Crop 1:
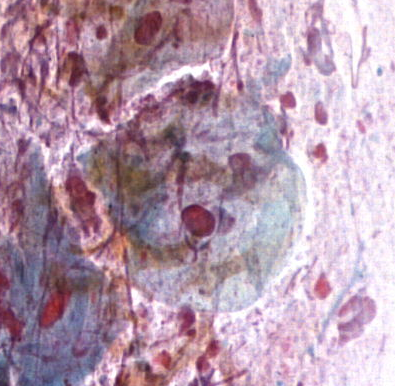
Digitized Pap smear, conventional preparation.
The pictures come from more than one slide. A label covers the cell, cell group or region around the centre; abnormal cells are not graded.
{"screening_result": "normal cells (NILM)"}
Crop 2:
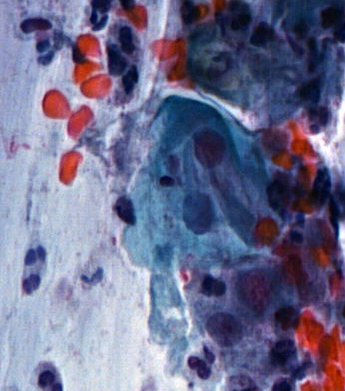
{"screening_result": "abnormal cells (epithelial cell abnormality)"}
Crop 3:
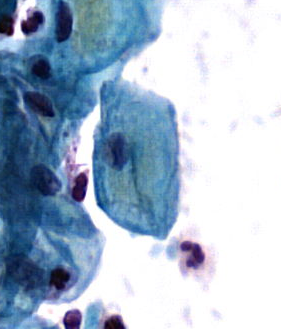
{"screening_result": "normal cells (NILM)"}
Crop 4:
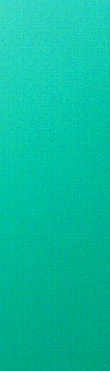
{"screening_result": "not interpretable"}
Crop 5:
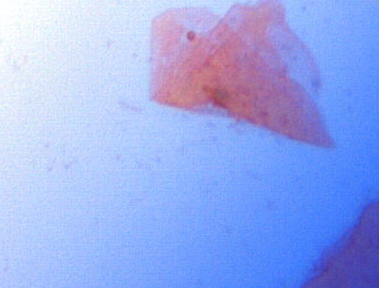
{"screening_result": "not interpretable"}